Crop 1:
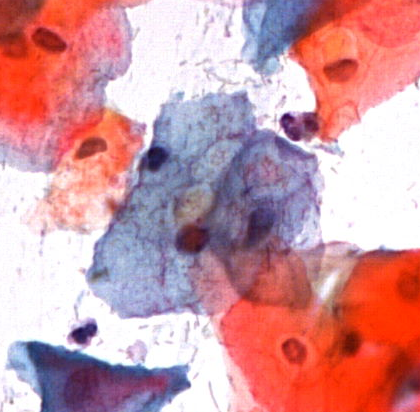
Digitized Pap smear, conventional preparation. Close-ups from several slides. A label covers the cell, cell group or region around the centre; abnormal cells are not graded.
Interpretation: negative for intraepithelial lesion or malignancy (NILM).
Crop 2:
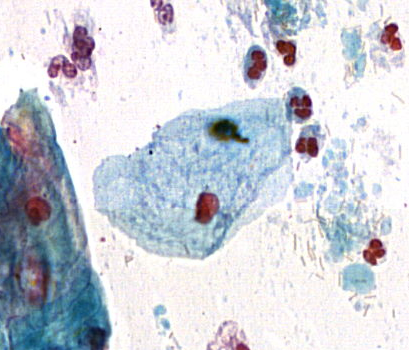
Seen here: negative for intraepithelial lesion or malignancy (NILM).
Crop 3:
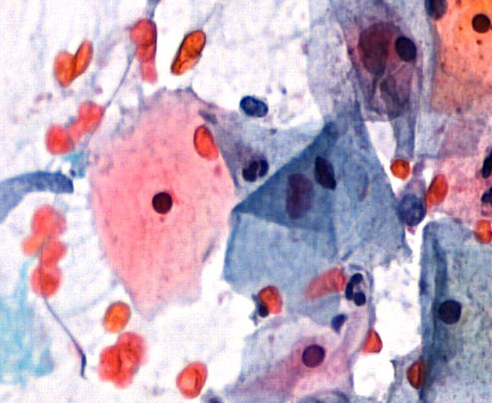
Seen here: negative for intraepithelial lesion or malignancy (NILM).
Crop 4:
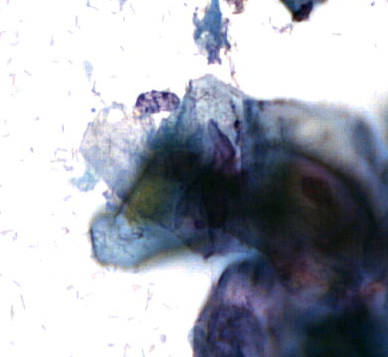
Interpretation: not interpretable.
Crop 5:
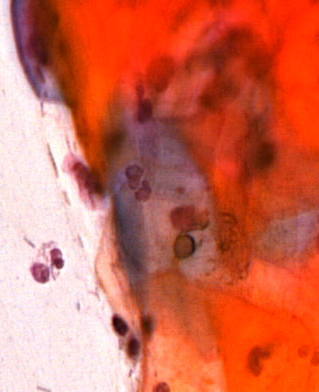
Classified as not interpretable.
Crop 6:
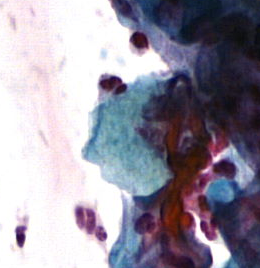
Classified as not interpretable.